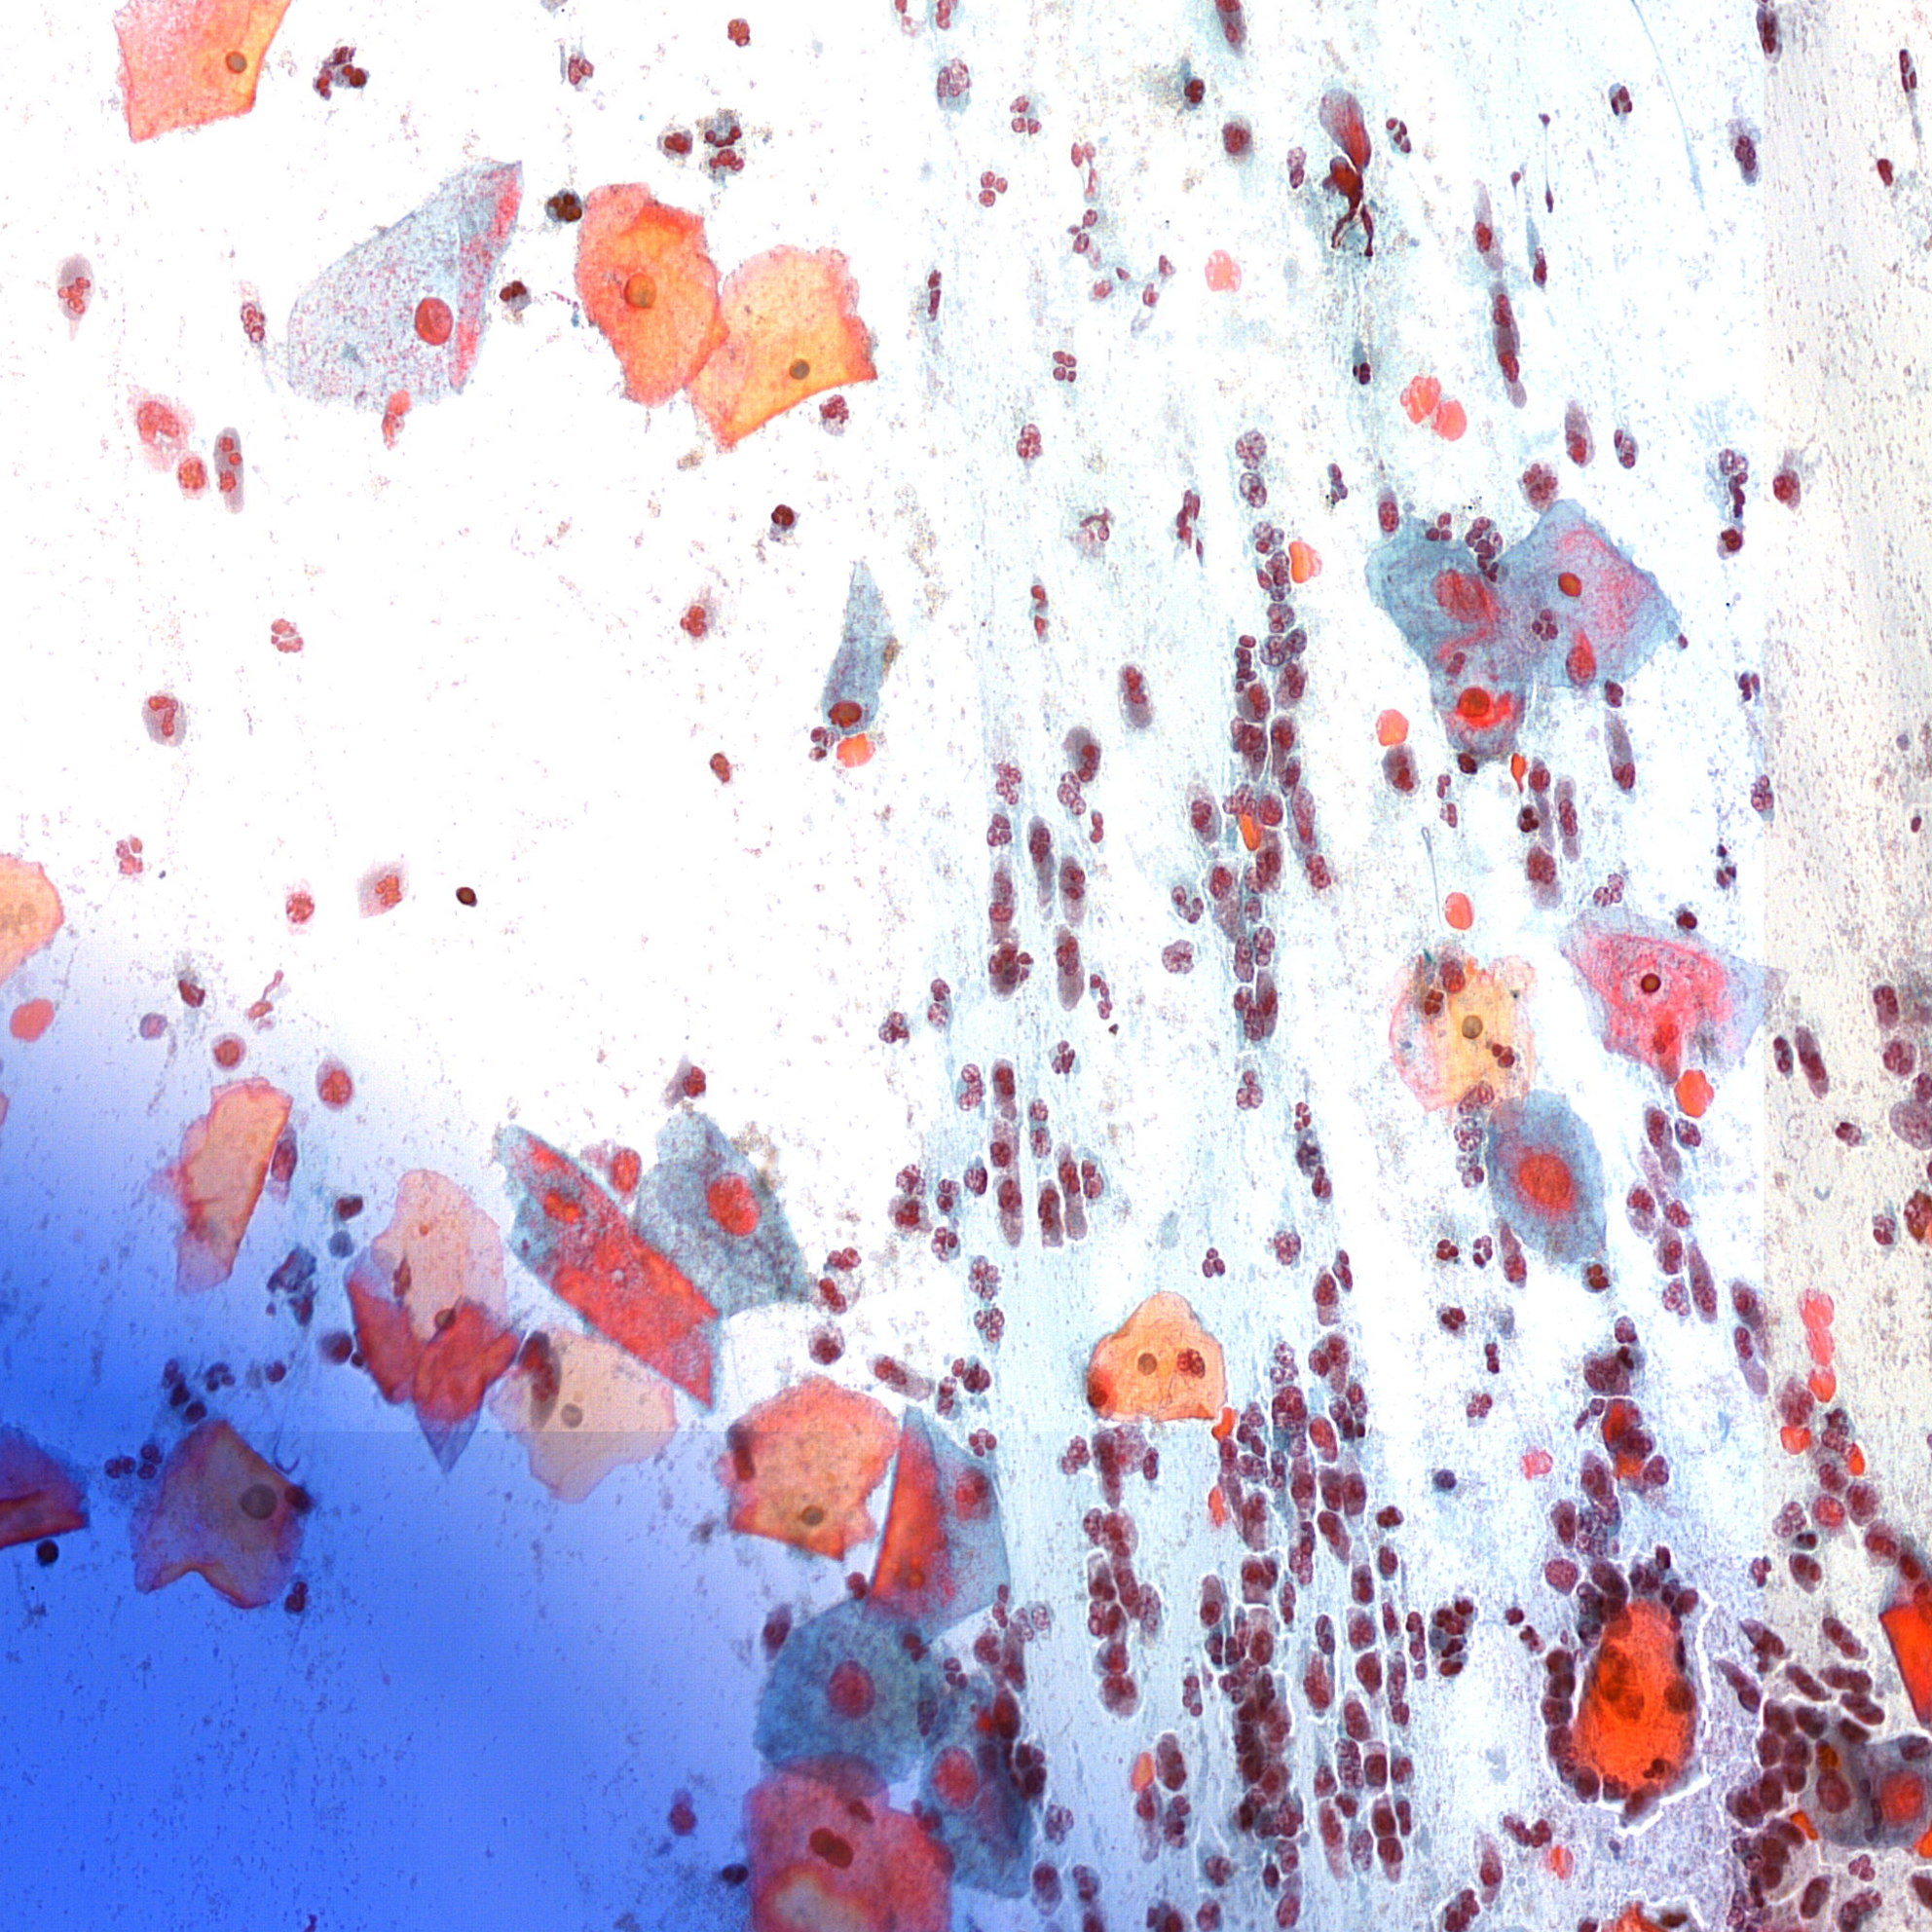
Papanicolaou-stained cervical smear.
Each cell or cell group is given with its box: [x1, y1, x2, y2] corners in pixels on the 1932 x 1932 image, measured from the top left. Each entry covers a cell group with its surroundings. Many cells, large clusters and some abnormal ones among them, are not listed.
Normal, NILM at [483, 108, 972, 527]